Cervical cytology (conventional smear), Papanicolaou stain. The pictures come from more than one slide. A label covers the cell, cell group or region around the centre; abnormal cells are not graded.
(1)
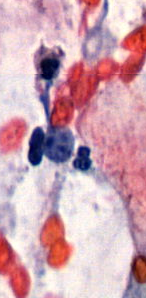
Screening result: unsuitable for assessment
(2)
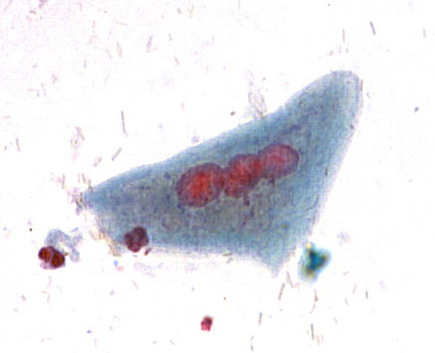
Screening result: abnormal cells (epithelial cell abnormality)
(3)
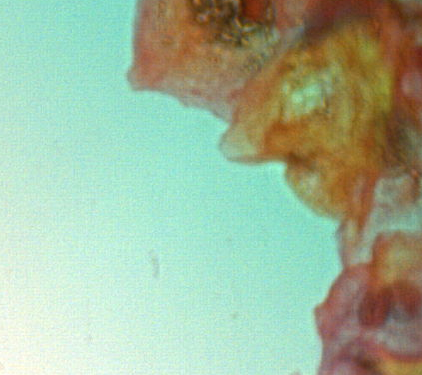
Screening result: unsuitable for assessment